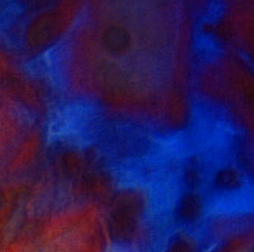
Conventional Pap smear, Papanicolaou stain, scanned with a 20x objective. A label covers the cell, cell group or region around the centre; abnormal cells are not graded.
Read as not interpretable.